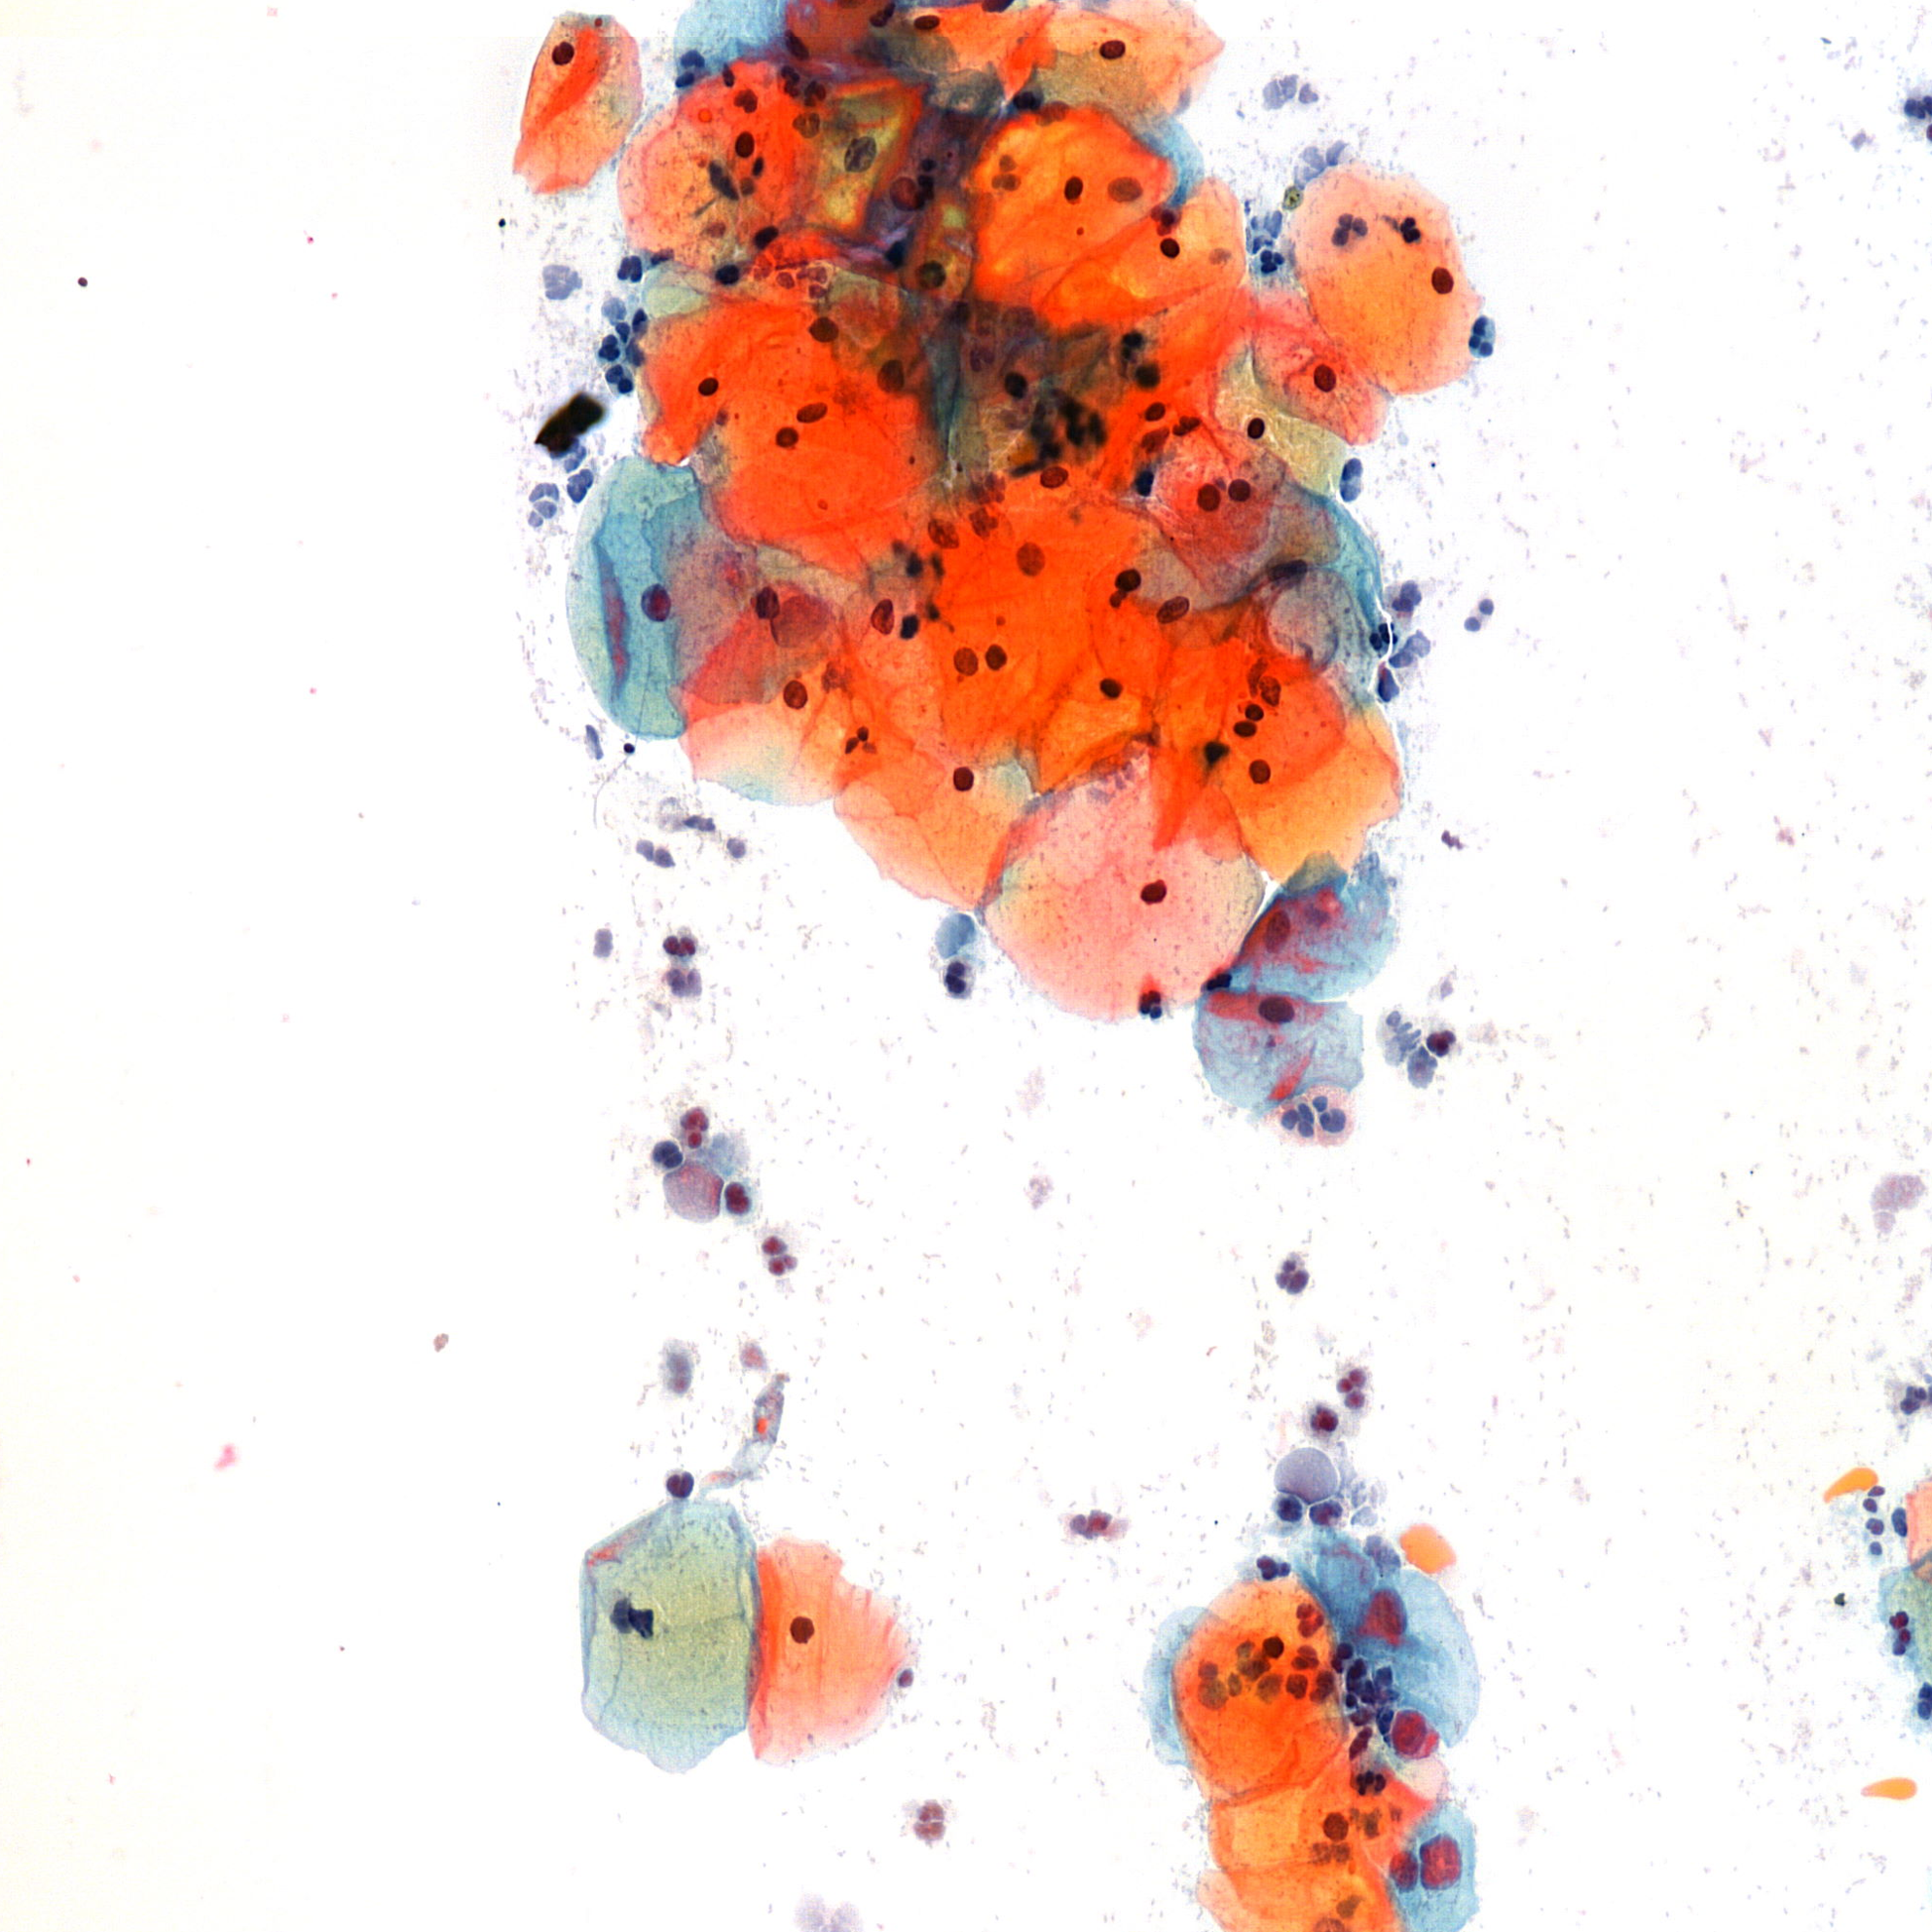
Conventional Pap smear, Papanicolaou stain, scanned with a 20x objective.
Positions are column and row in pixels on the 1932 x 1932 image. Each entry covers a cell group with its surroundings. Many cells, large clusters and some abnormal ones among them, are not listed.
Normal, NILM: column 1292, row 987; column 670, row 1635
Not interpretable: column 1913, row 1608